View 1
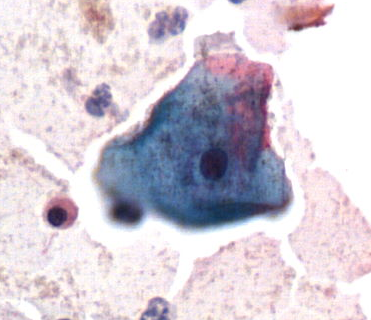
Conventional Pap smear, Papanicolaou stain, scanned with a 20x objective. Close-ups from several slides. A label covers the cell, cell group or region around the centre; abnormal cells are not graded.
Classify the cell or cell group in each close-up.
No epithelial abnormality (NILM).
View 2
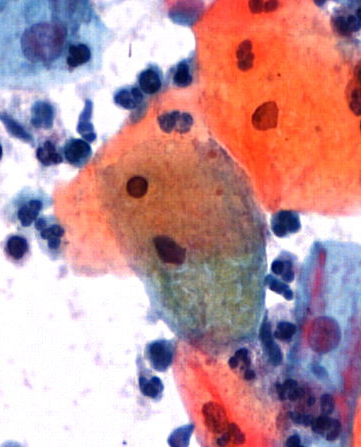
Seen here: no epithelial abnormality (NILM).